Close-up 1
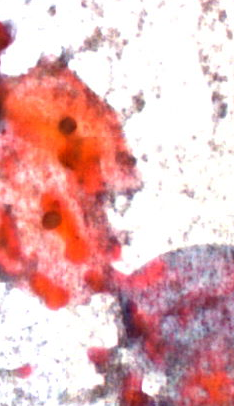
Conventional Pap smear, Papanicolaou stain, scanned with a 20x objective.
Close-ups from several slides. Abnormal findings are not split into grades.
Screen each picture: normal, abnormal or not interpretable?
Seen here: normal cells (NILM).
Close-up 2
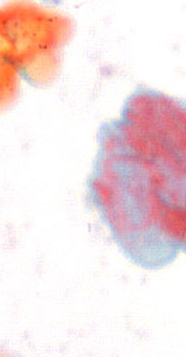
Classified as not suitable for evaluation.
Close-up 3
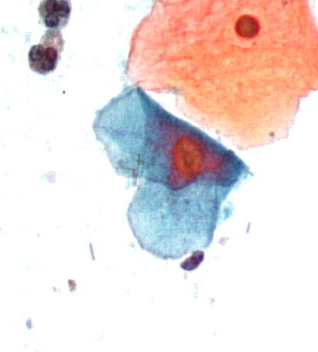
Classified as normal cells (NILM).
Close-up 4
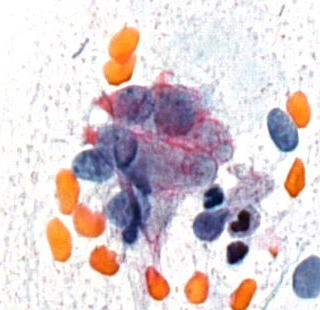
Seen here: normal cells (NILM).
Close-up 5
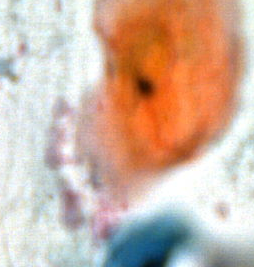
Classified as not suitable for evaluation.
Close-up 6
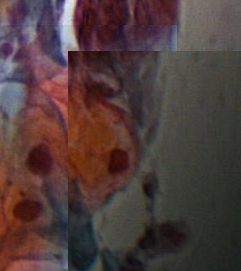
Seen here: normal cells (NILM).